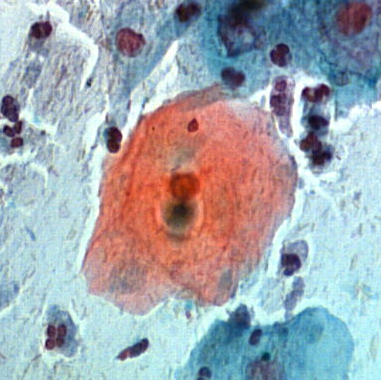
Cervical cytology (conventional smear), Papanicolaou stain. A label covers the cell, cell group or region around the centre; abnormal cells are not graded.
Classified as no epithelial abnormality (NILM).